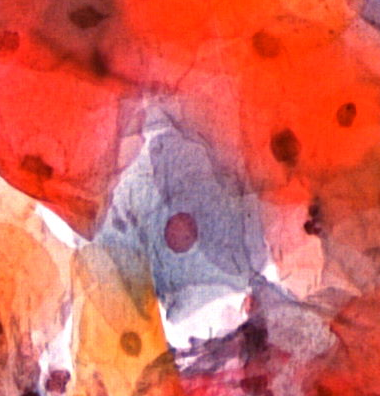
Conventional Pap smear, Papanicolaou stain, scanned with a 20x objective.
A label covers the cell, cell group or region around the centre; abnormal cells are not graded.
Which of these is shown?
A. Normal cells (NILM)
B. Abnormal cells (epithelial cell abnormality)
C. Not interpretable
A. Normal cells (NILM)